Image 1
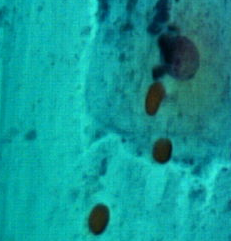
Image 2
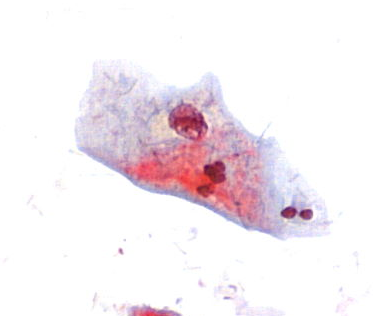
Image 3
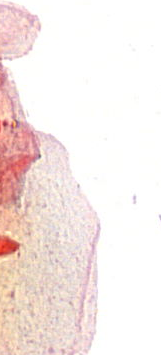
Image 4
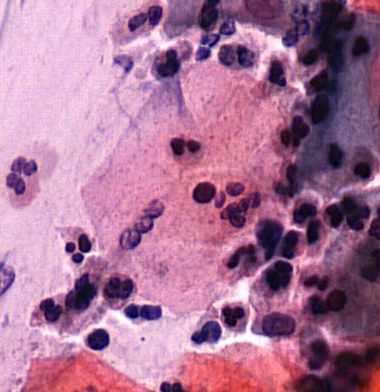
Cervical cytology (conventional smear), Papanicolaou stain.
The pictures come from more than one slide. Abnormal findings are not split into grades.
Image 1: normal, NILM
Image 2: normal, NILM
Image 3: not interpretable
Image 4: normal, NILM